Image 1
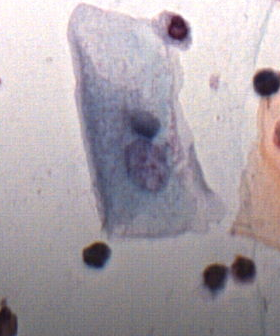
Papanicolaou-stained cervical smear.
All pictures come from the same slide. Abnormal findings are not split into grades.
Classified as normal, NILM.
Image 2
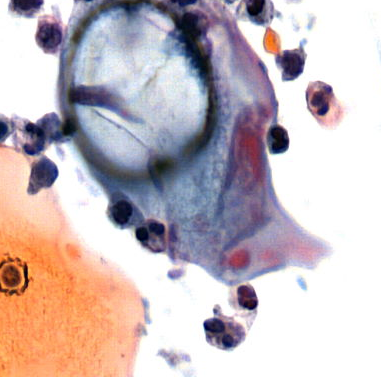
Seen here: normal, NILM.
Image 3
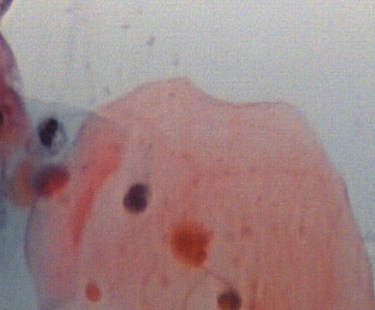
Read as normal, NILM.
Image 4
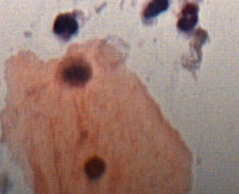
Normal, NILM.
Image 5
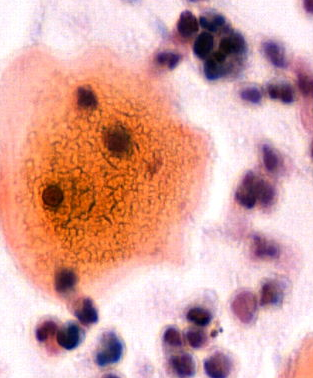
Read as normal, NILM.